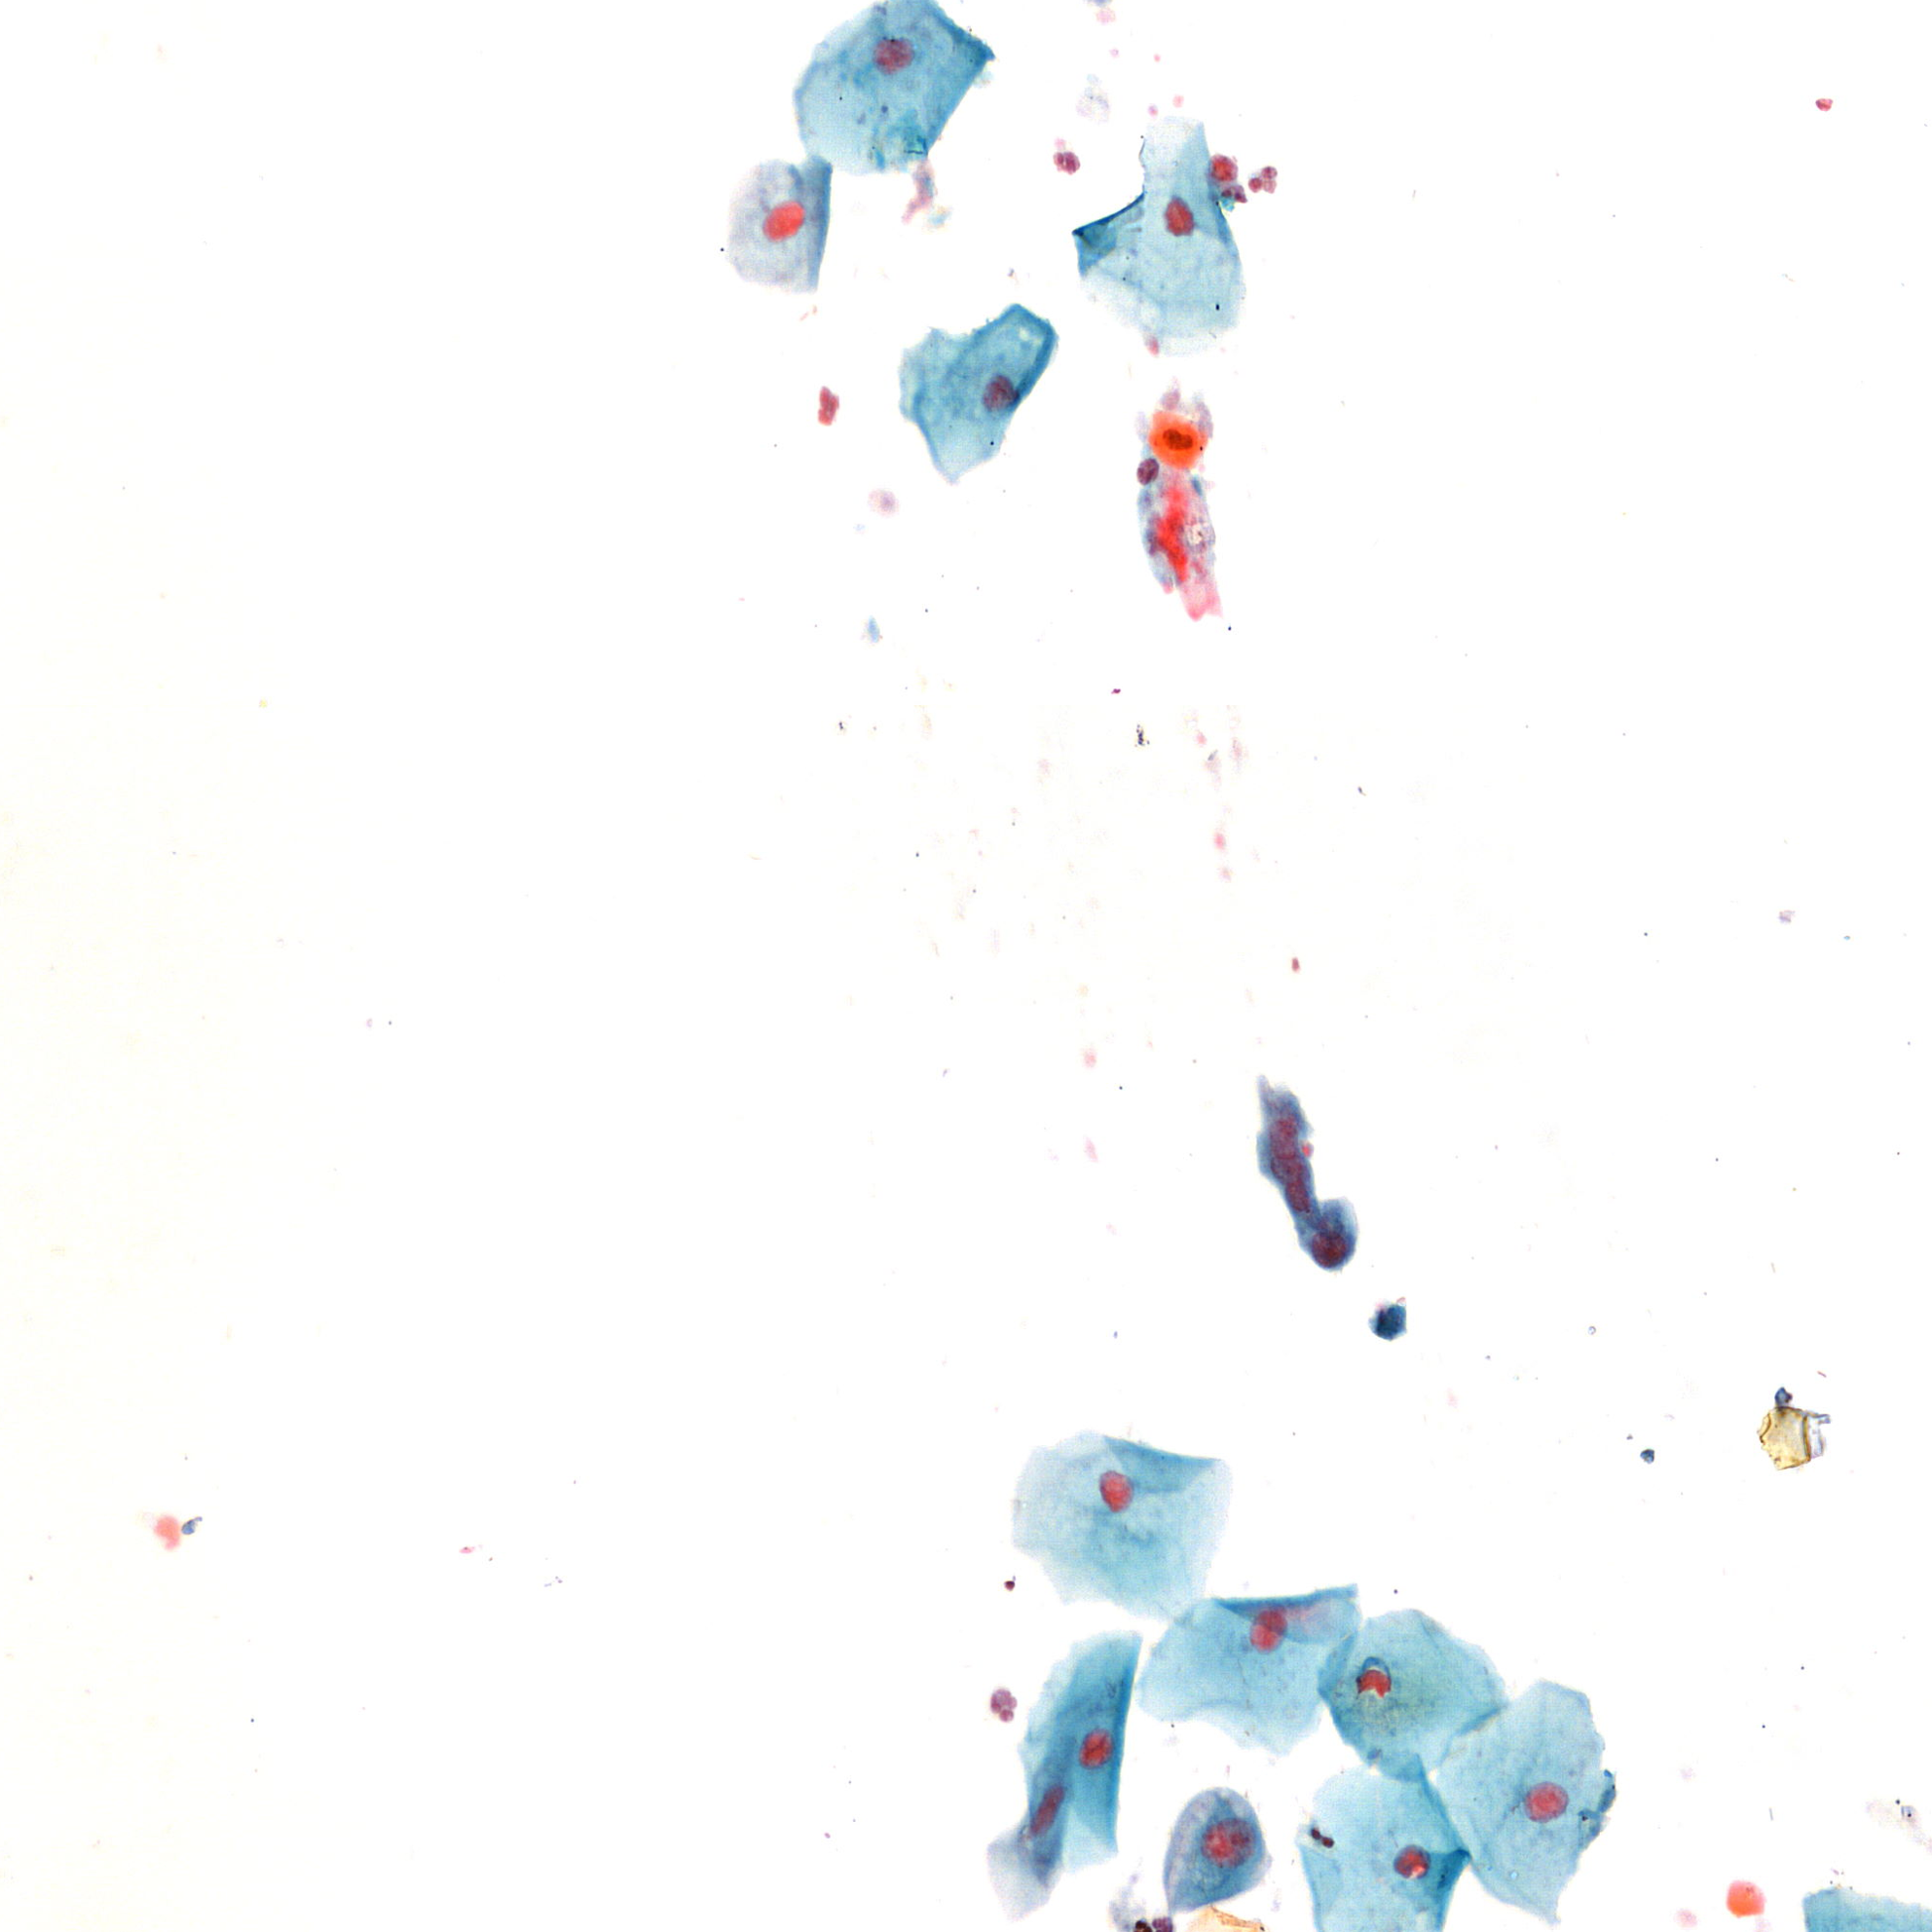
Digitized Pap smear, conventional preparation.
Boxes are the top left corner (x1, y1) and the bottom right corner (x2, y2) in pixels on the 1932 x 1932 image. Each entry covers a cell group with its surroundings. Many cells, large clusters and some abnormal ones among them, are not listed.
1. Negative for intraepithelial lesion or malignancy (NILM): x1=807, y1=212, x2=1145, y2=557